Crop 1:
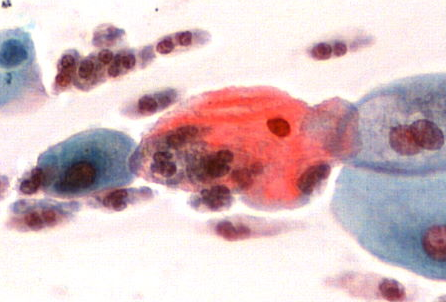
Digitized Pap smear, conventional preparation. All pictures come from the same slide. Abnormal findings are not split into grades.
Epithelial cell abnormality.
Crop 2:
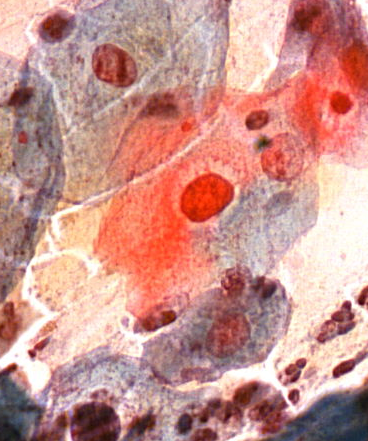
Classified as epithelial cell abnormality.
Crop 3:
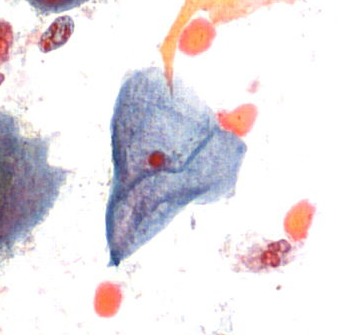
Normal, NILM.
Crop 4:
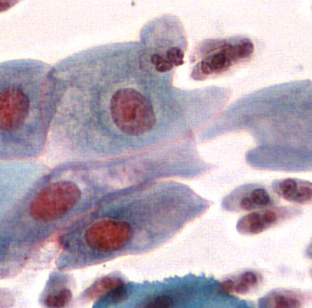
Classified as epithelial cell abnormality.